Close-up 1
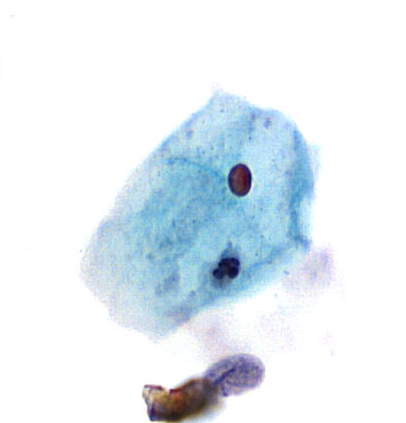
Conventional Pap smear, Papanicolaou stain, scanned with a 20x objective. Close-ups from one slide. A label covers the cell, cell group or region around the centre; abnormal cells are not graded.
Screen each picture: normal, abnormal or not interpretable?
Interpretation: negative for intraepithelial lesion or malignancy (NILM).
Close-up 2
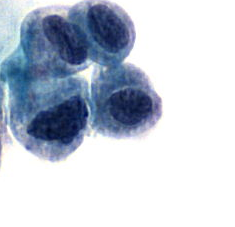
Interpretation: abnormal cells (epithelial cell abnormality).
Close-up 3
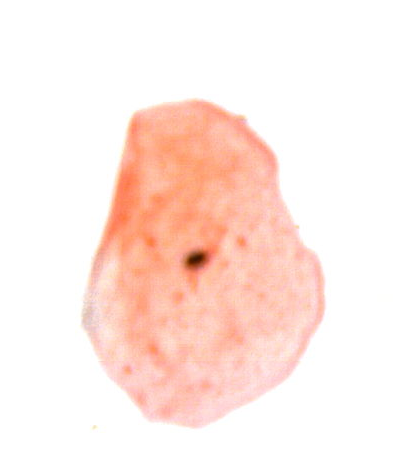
Classified as negative for intraepithelial lesion or malignancy (NILM).